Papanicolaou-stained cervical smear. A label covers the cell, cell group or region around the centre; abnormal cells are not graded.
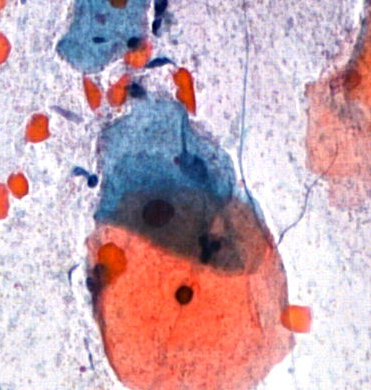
Seen here: normal cells (NILM).